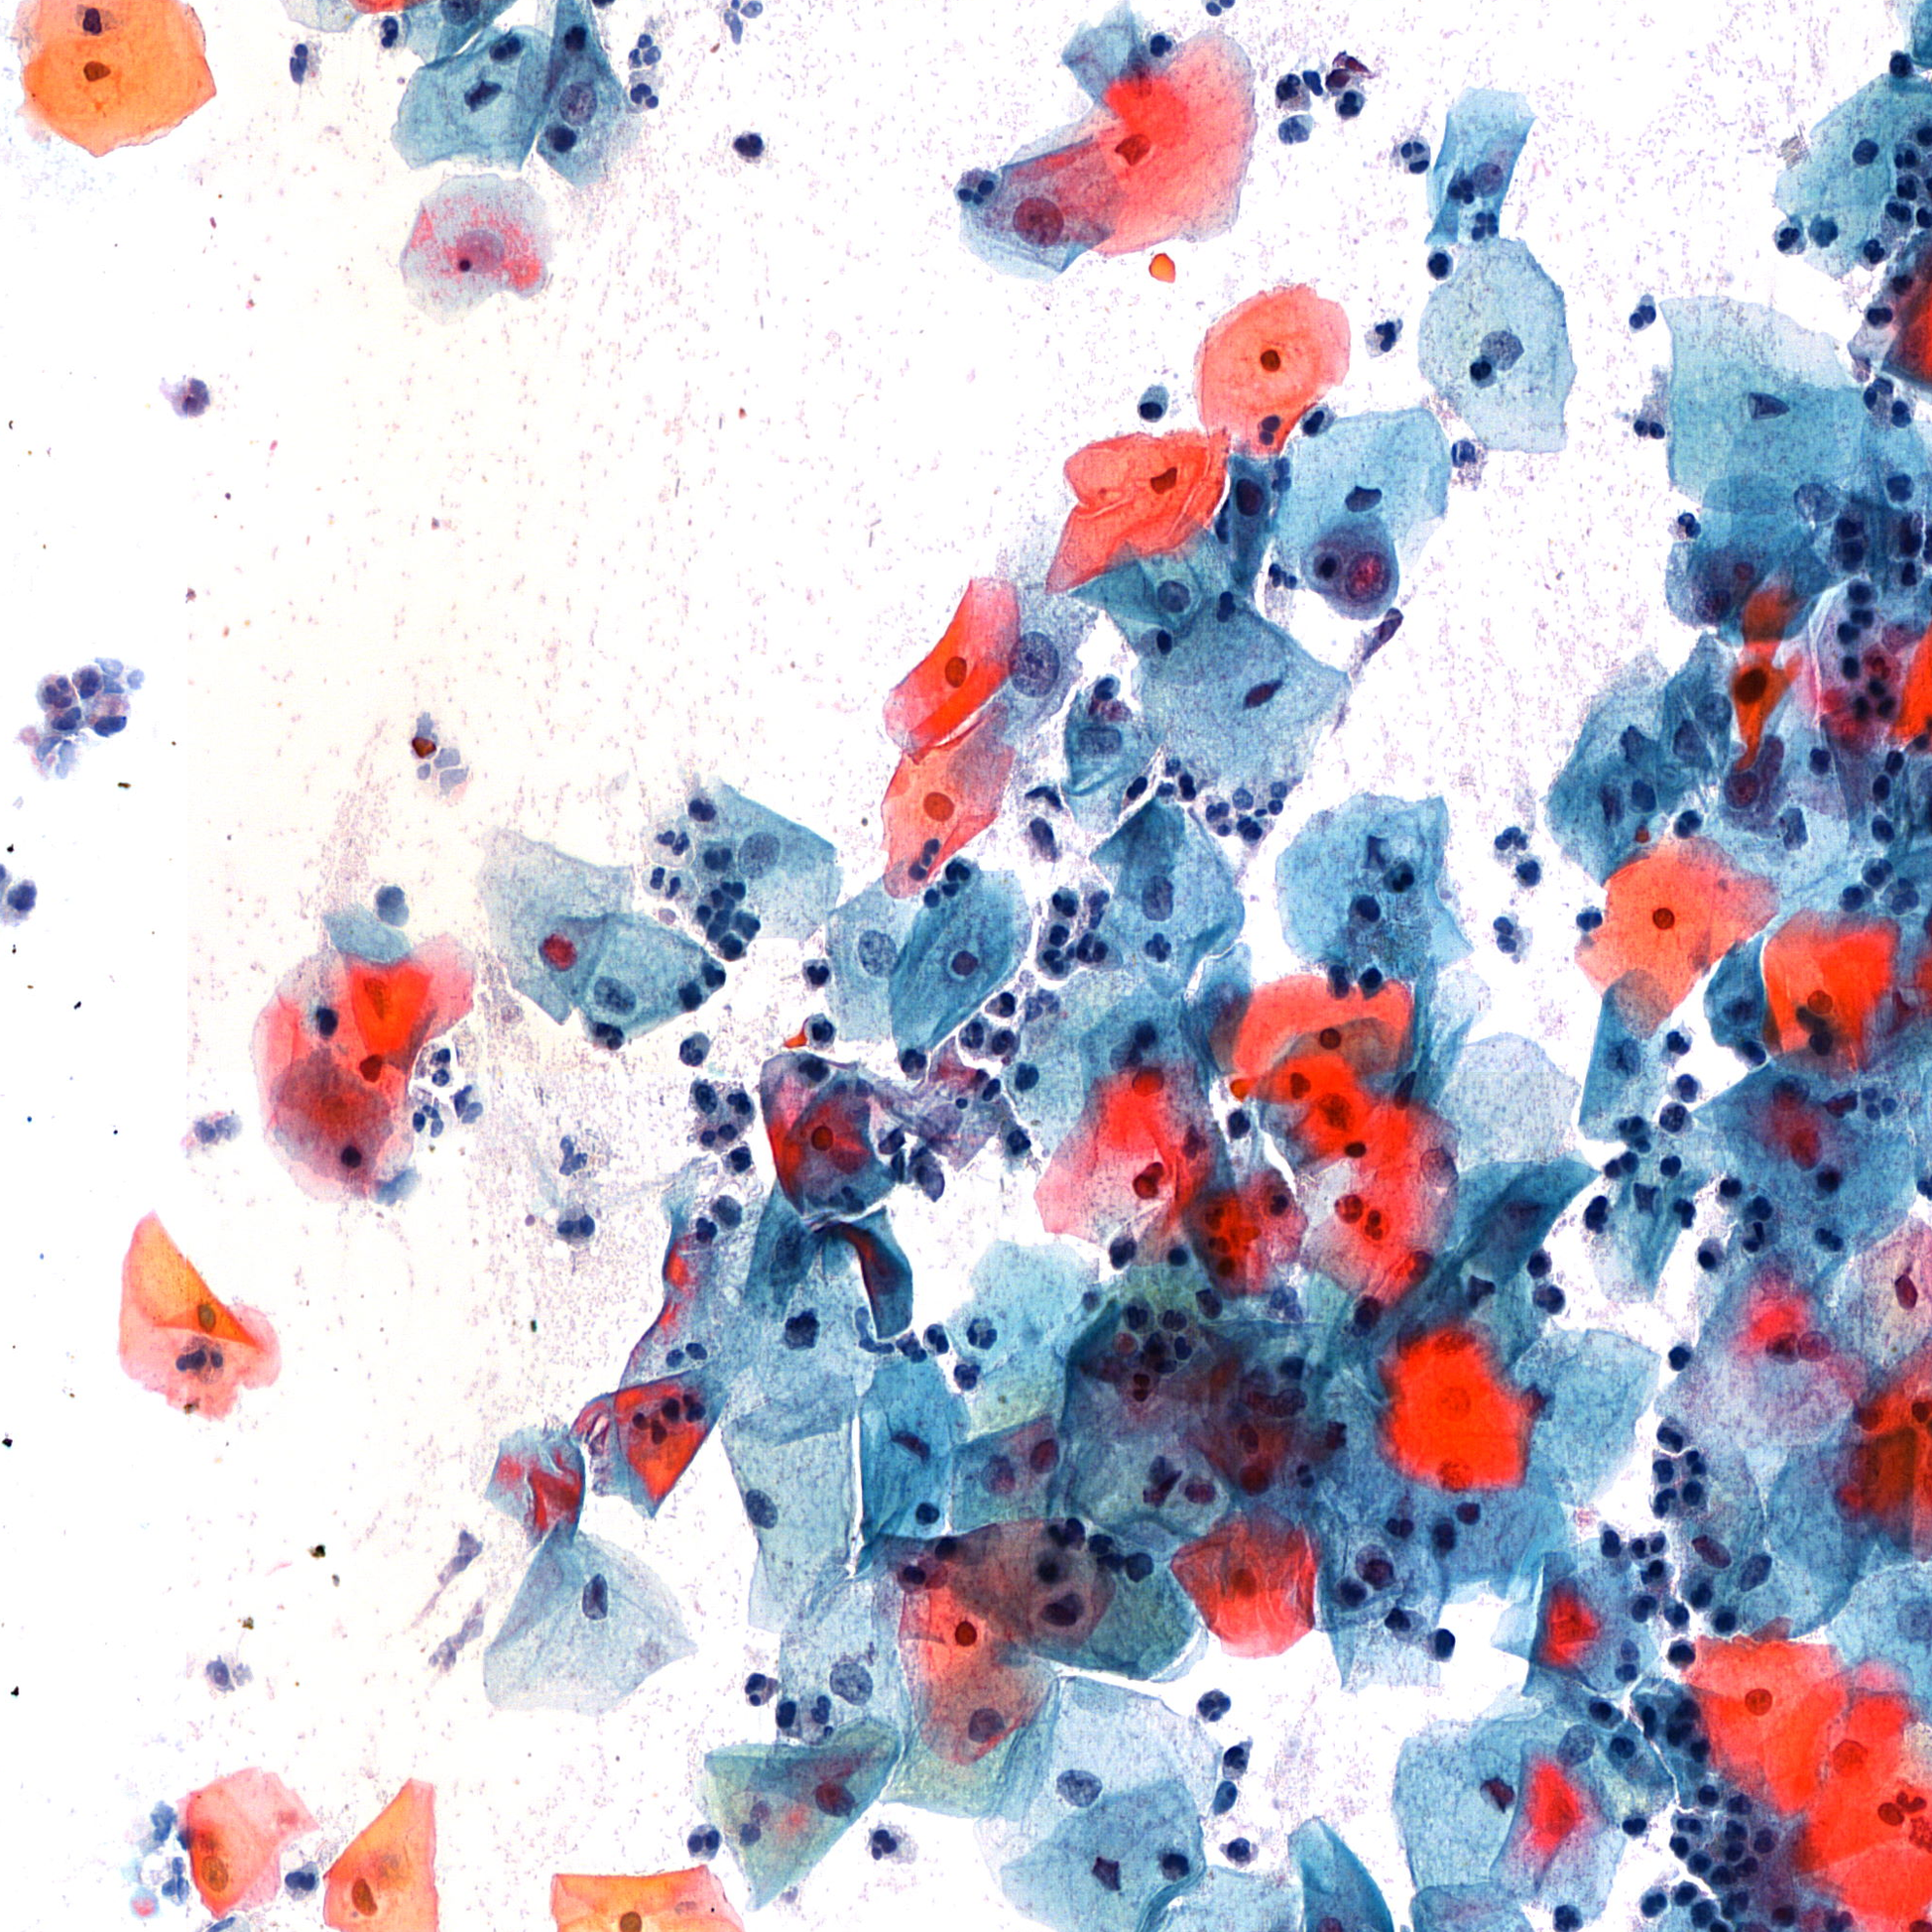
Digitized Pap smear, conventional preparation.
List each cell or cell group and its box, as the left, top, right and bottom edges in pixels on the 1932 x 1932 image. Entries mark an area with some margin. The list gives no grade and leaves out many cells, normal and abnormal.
No epithelial abnormality (NILM): left=281, top=0, right=698, bottom=254; left=1182, top=705, right=1549, bottom=1089; left=167, top=824, right=546, bottom=1293; left=1486, top=922, right=1743, bottom=1230; left=73, top=1681, right=382, bottom=1932